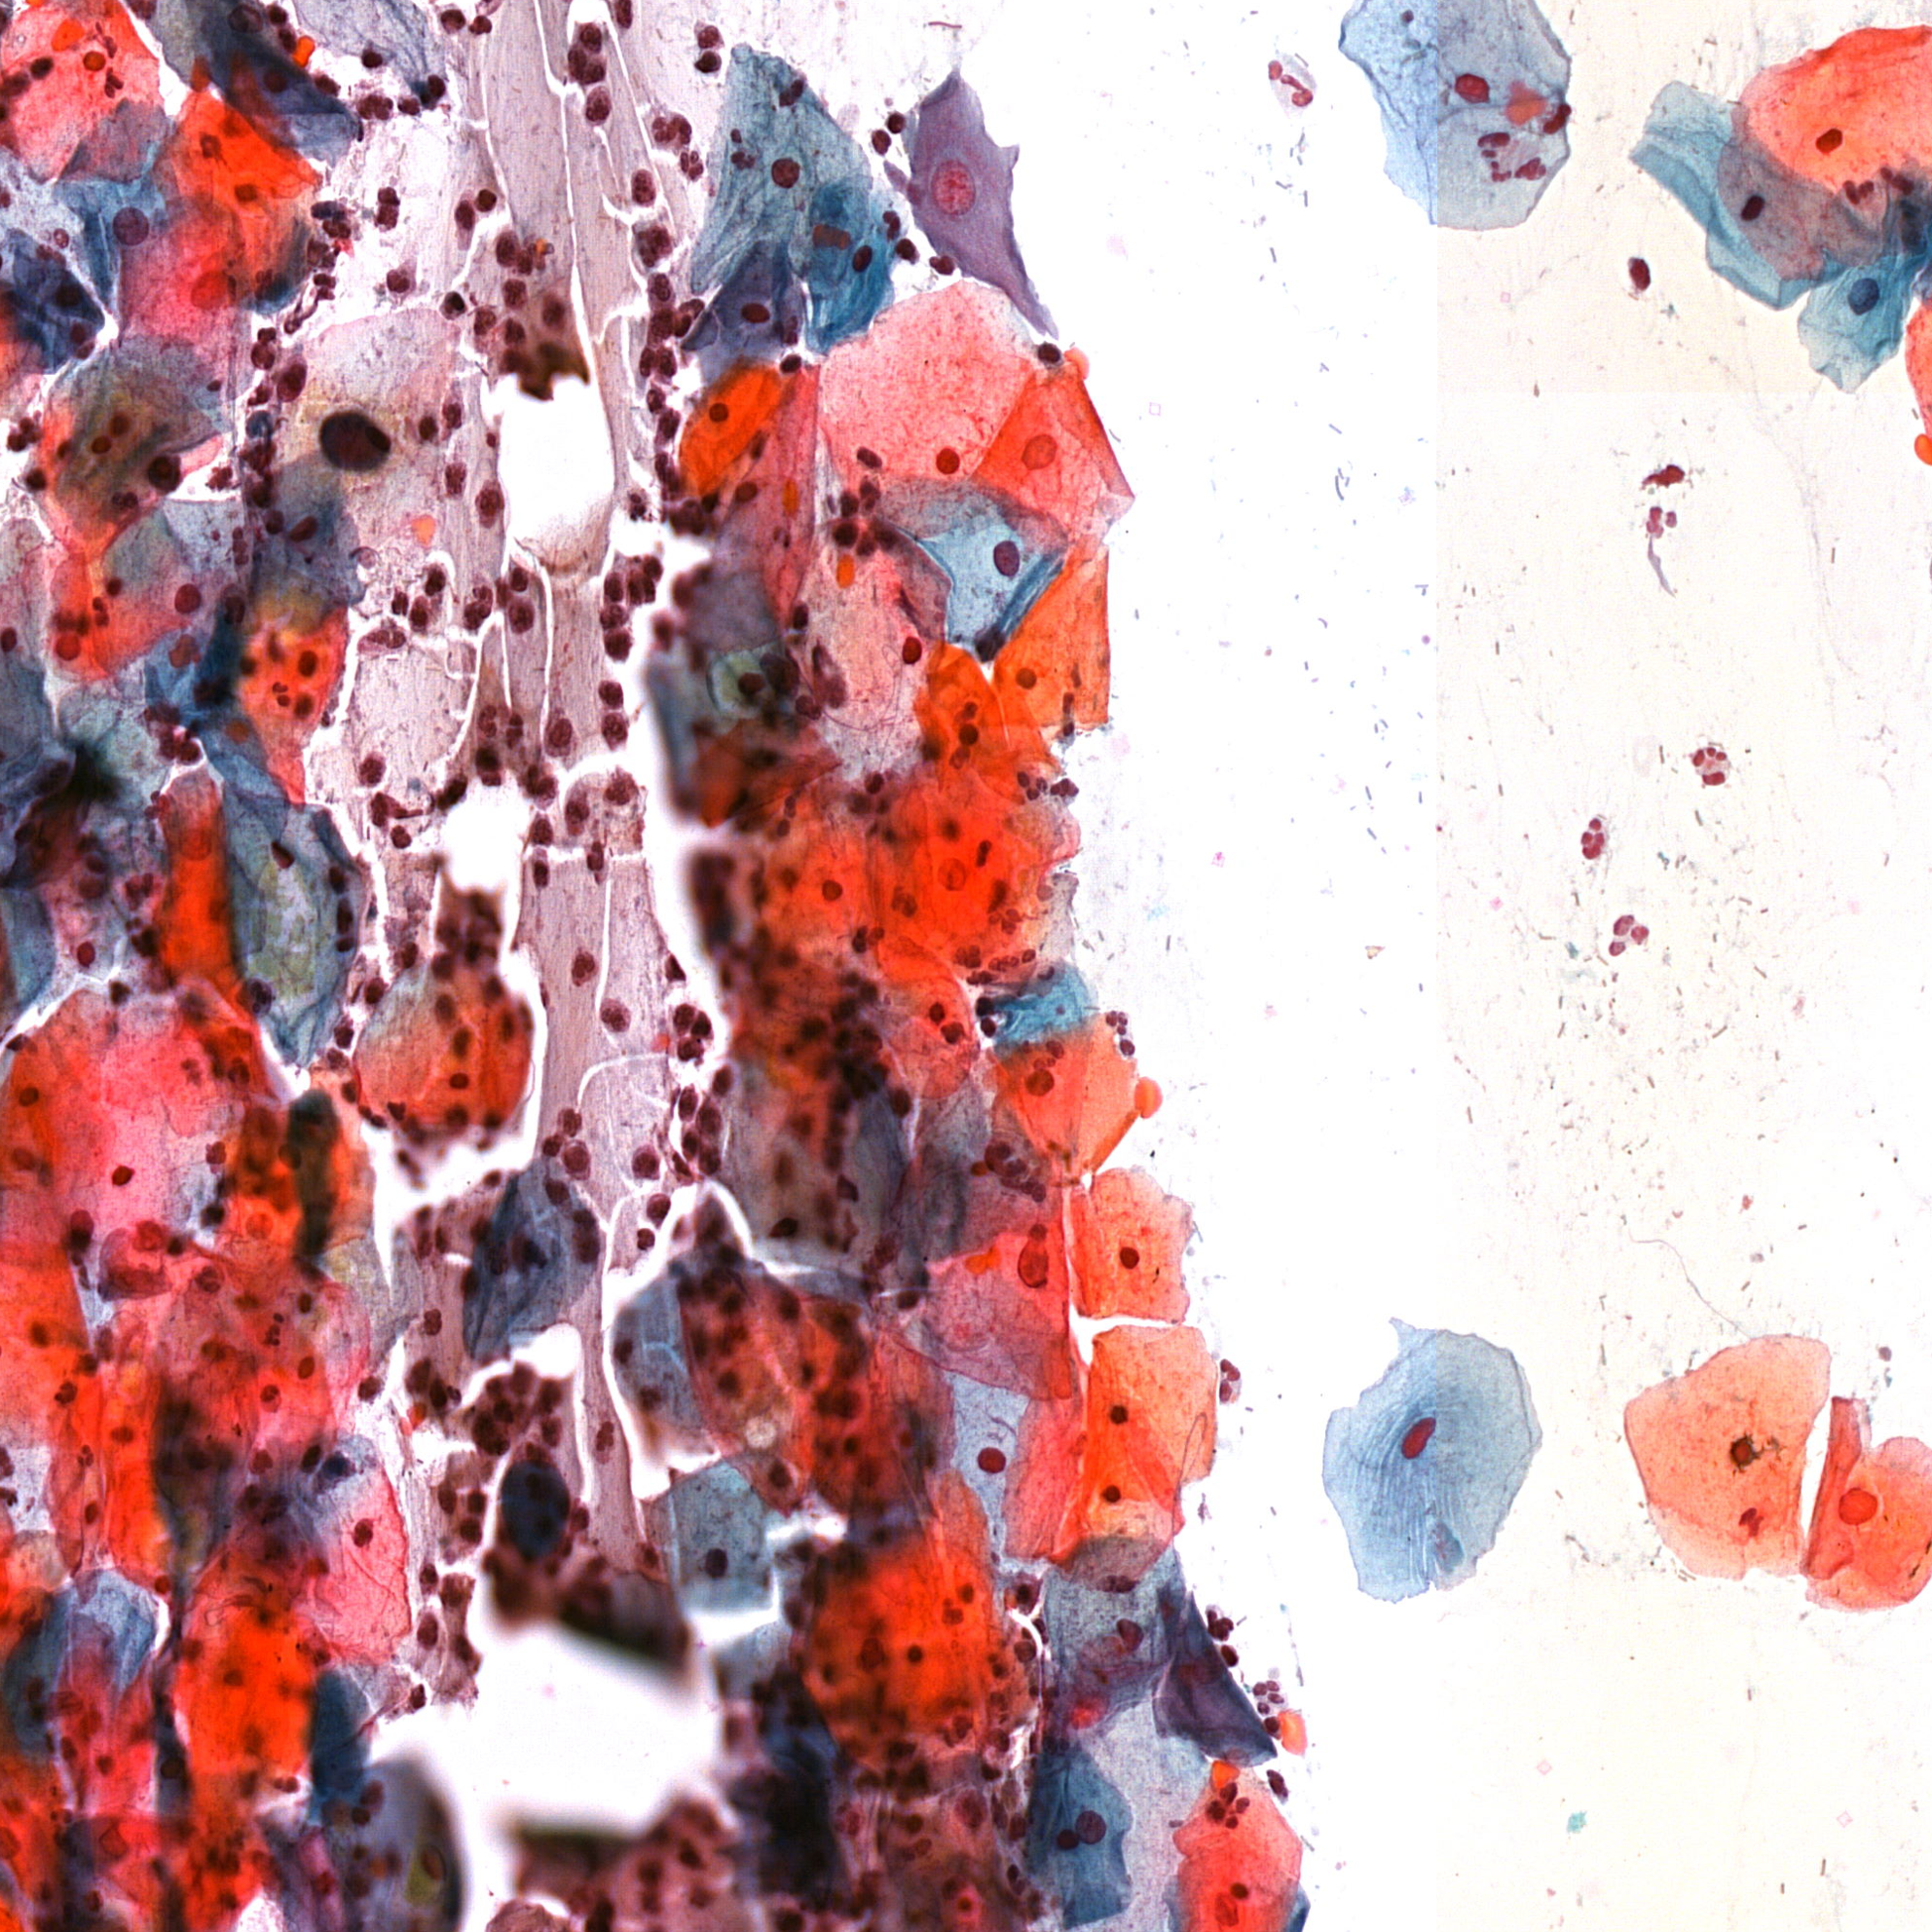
Digitized Pap smear, conventional preparation.
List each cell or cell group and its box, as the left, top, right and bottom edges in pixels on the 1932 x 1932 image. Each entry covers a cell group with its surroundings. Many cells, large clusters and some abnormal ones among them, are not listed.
- left=821, top=0, right=1113, bottom=375: abnormal cells (epithelial cell abnormality)